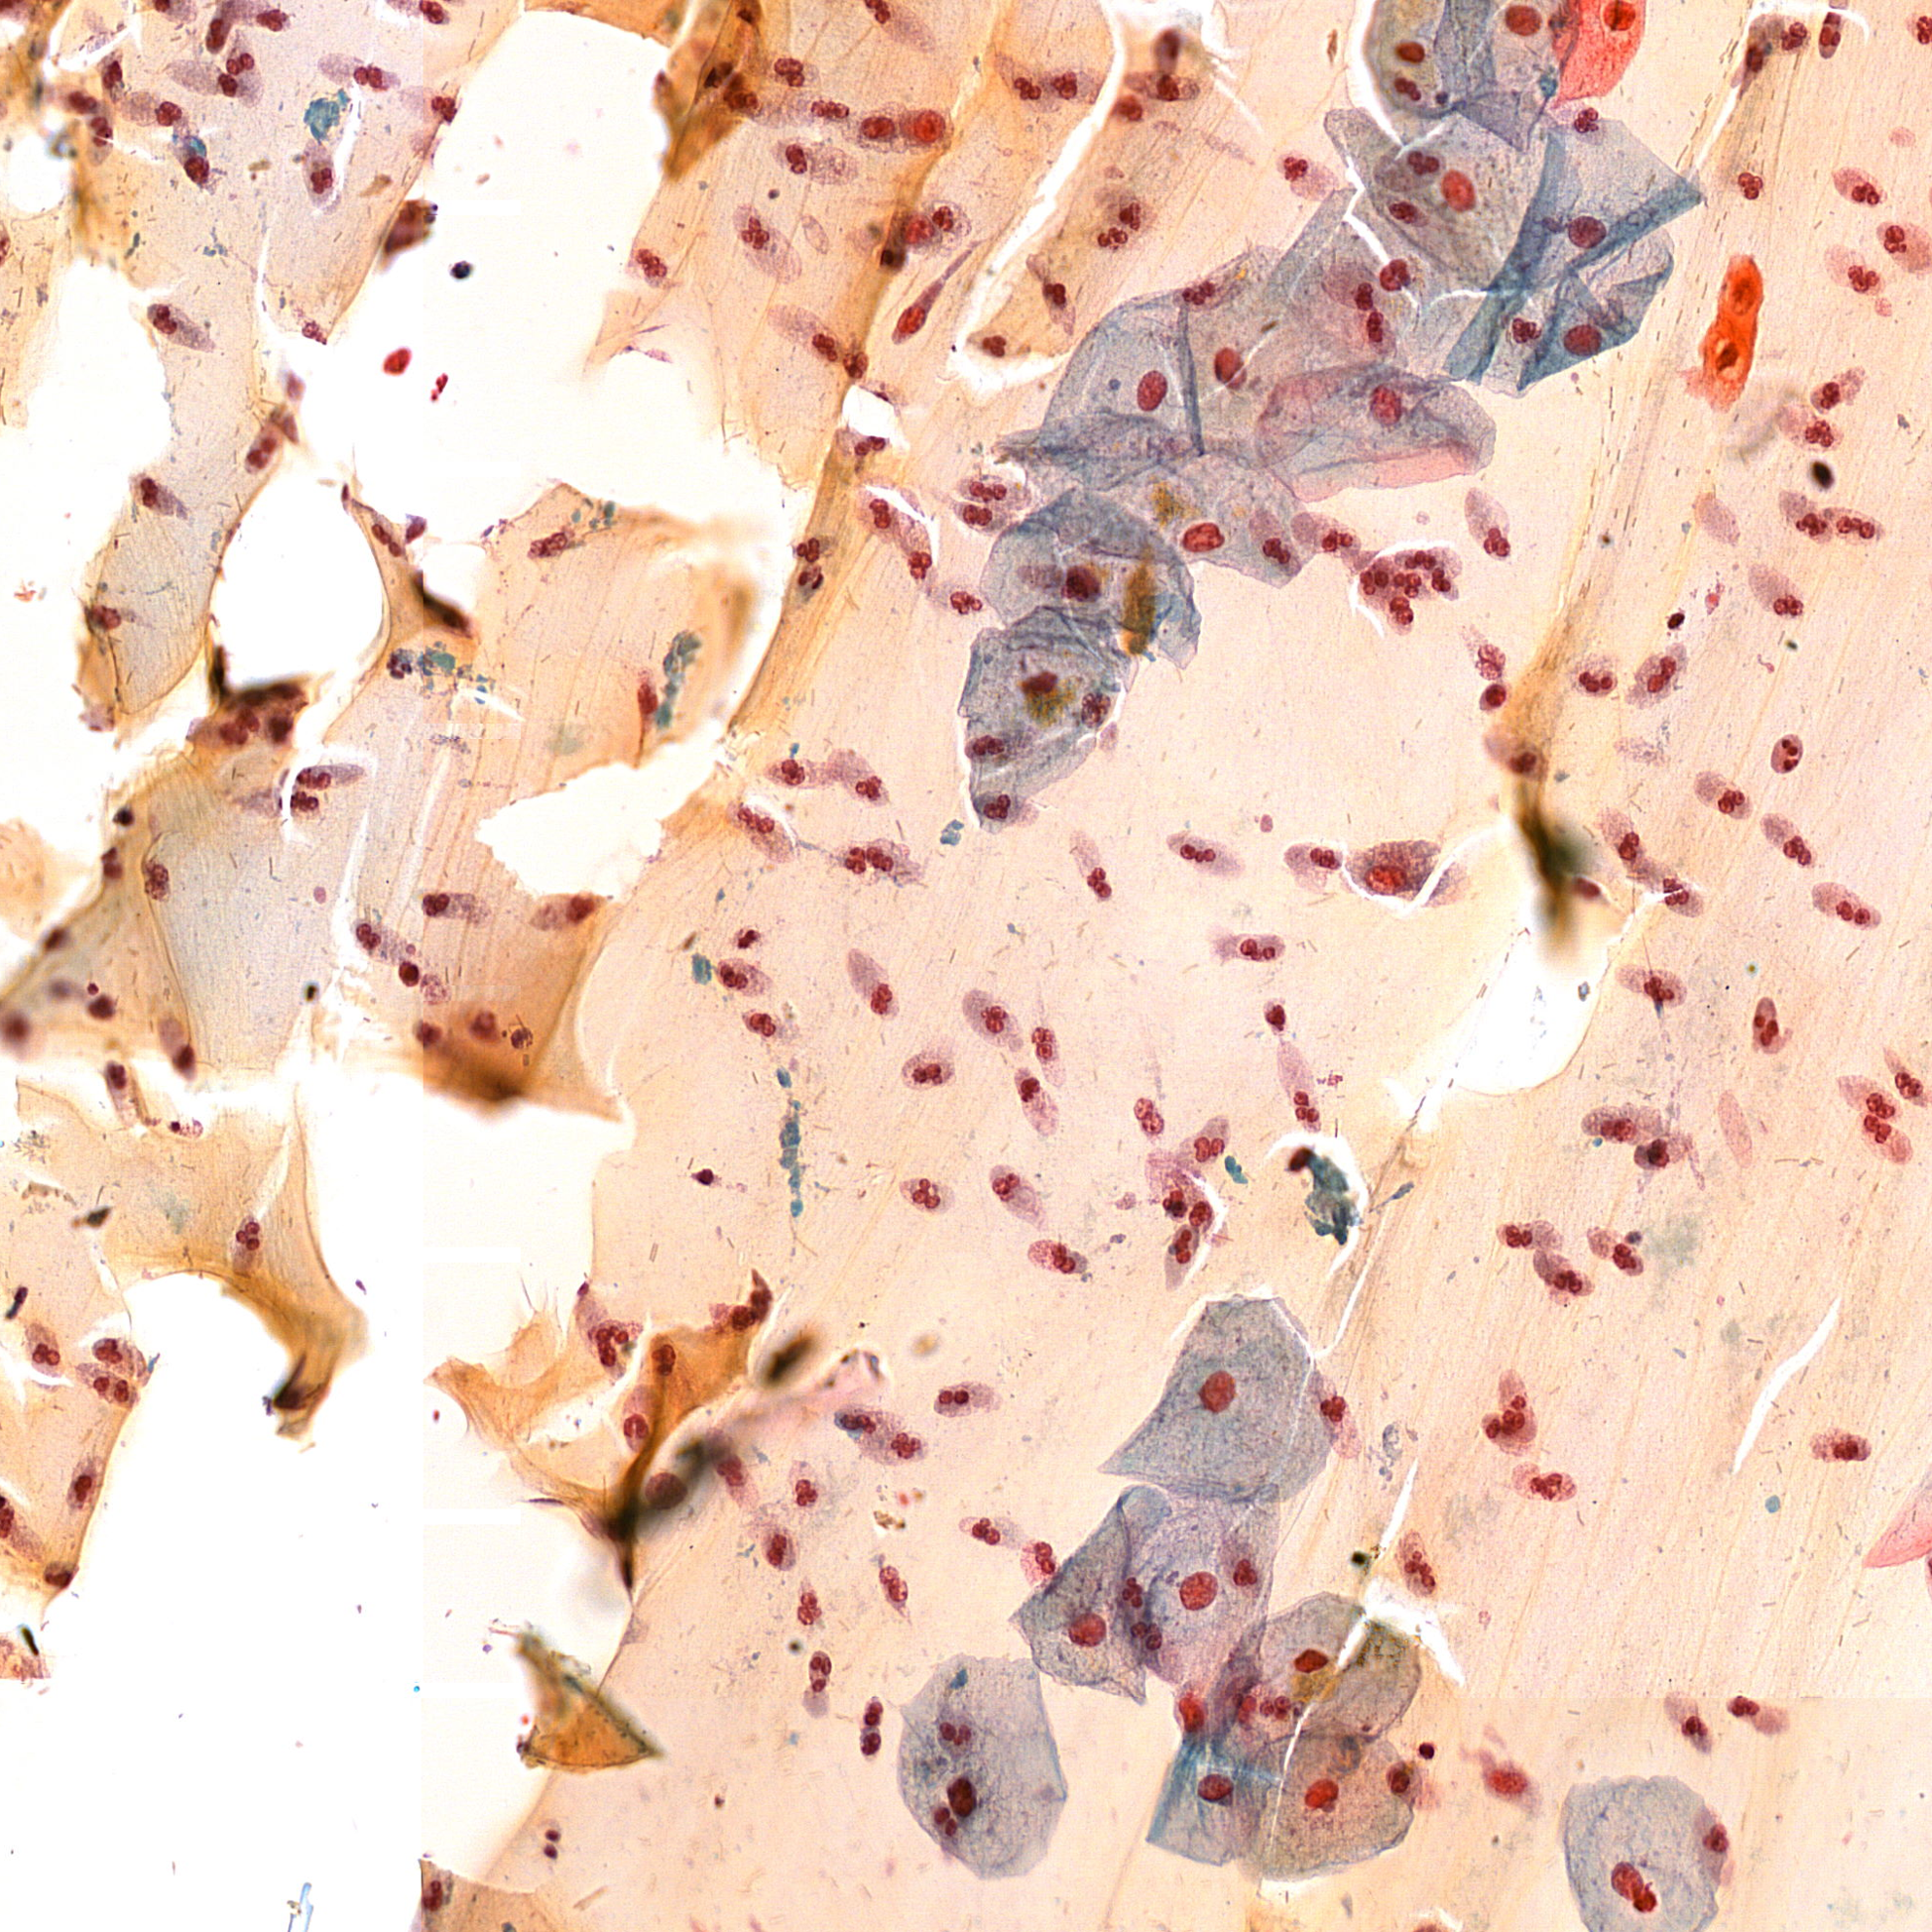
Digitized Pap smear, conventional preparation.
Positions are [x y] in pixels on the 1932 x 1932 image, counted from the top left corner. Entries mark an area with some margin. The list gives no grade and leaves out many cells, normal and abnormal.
- [197 43]: normal cells (NILM)
- [1457 49]: normal cells (NILM)
- [1764 321]: epithelial cell abnormality
- [272 1271]: not interpretable
- [1334 1694]: normal cells (NILM)